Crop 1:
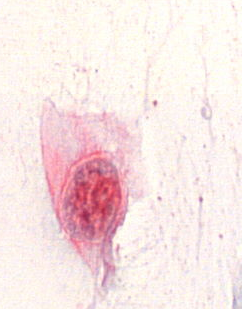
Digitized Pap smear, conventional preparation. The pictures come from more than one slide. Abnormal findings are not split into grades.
Screening result: abnormal epithelial cells
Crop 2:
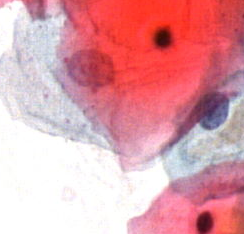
Screening result: unsuitable for assessment
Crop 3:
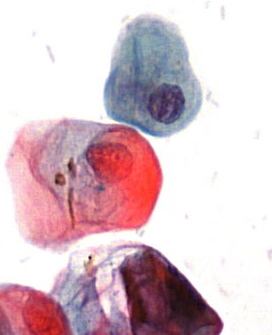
Screening result: abnormal epithelial cells
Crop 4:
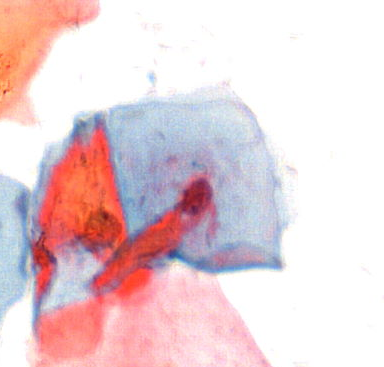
Screening result: normal cells (NILM)